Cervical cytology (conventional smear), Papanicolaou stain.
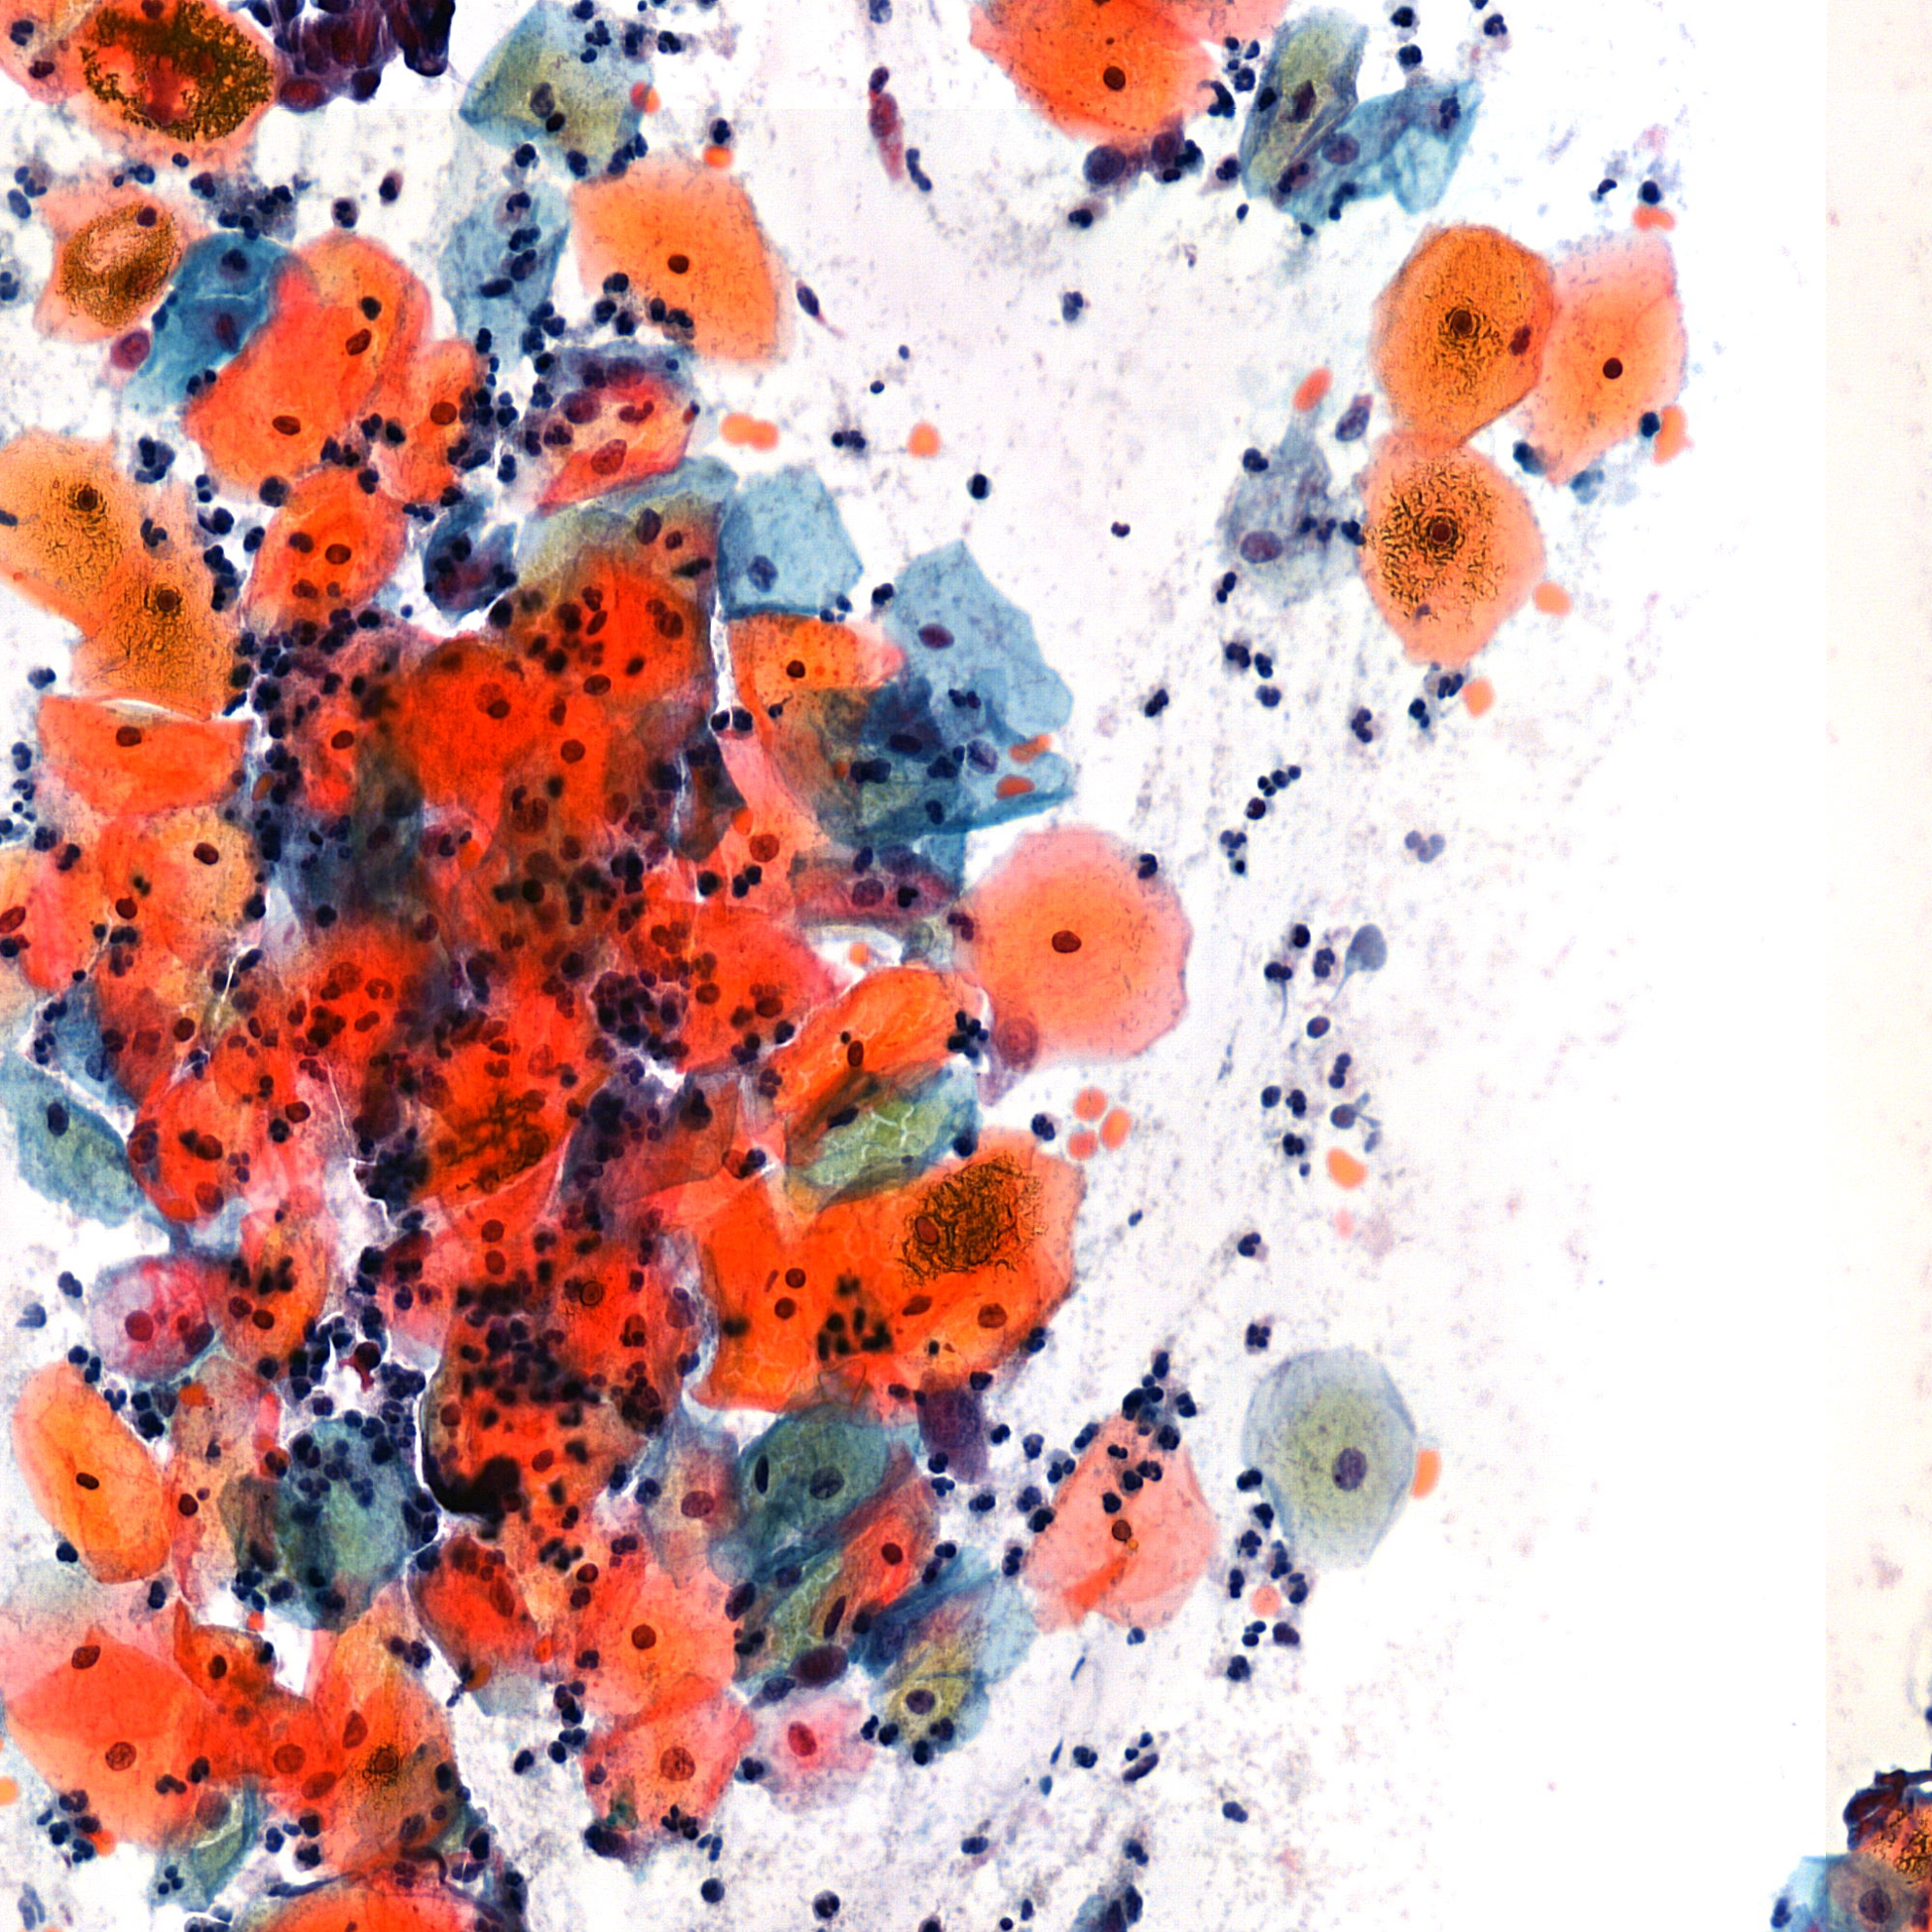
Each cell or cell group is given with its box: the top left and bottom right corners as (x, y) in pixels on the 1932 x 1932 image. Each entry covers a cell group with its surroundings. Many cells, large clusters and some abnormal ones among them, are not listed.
Normal, NILM: (1136, 344), (1427, 683); (690, 455), (1164, 939); (0, 976), (254, 1312); (1694, 1760), (1932, 1932)
Not interpretable: (690, 984), (1069, 1283); (551, 1275), (771, 1512)